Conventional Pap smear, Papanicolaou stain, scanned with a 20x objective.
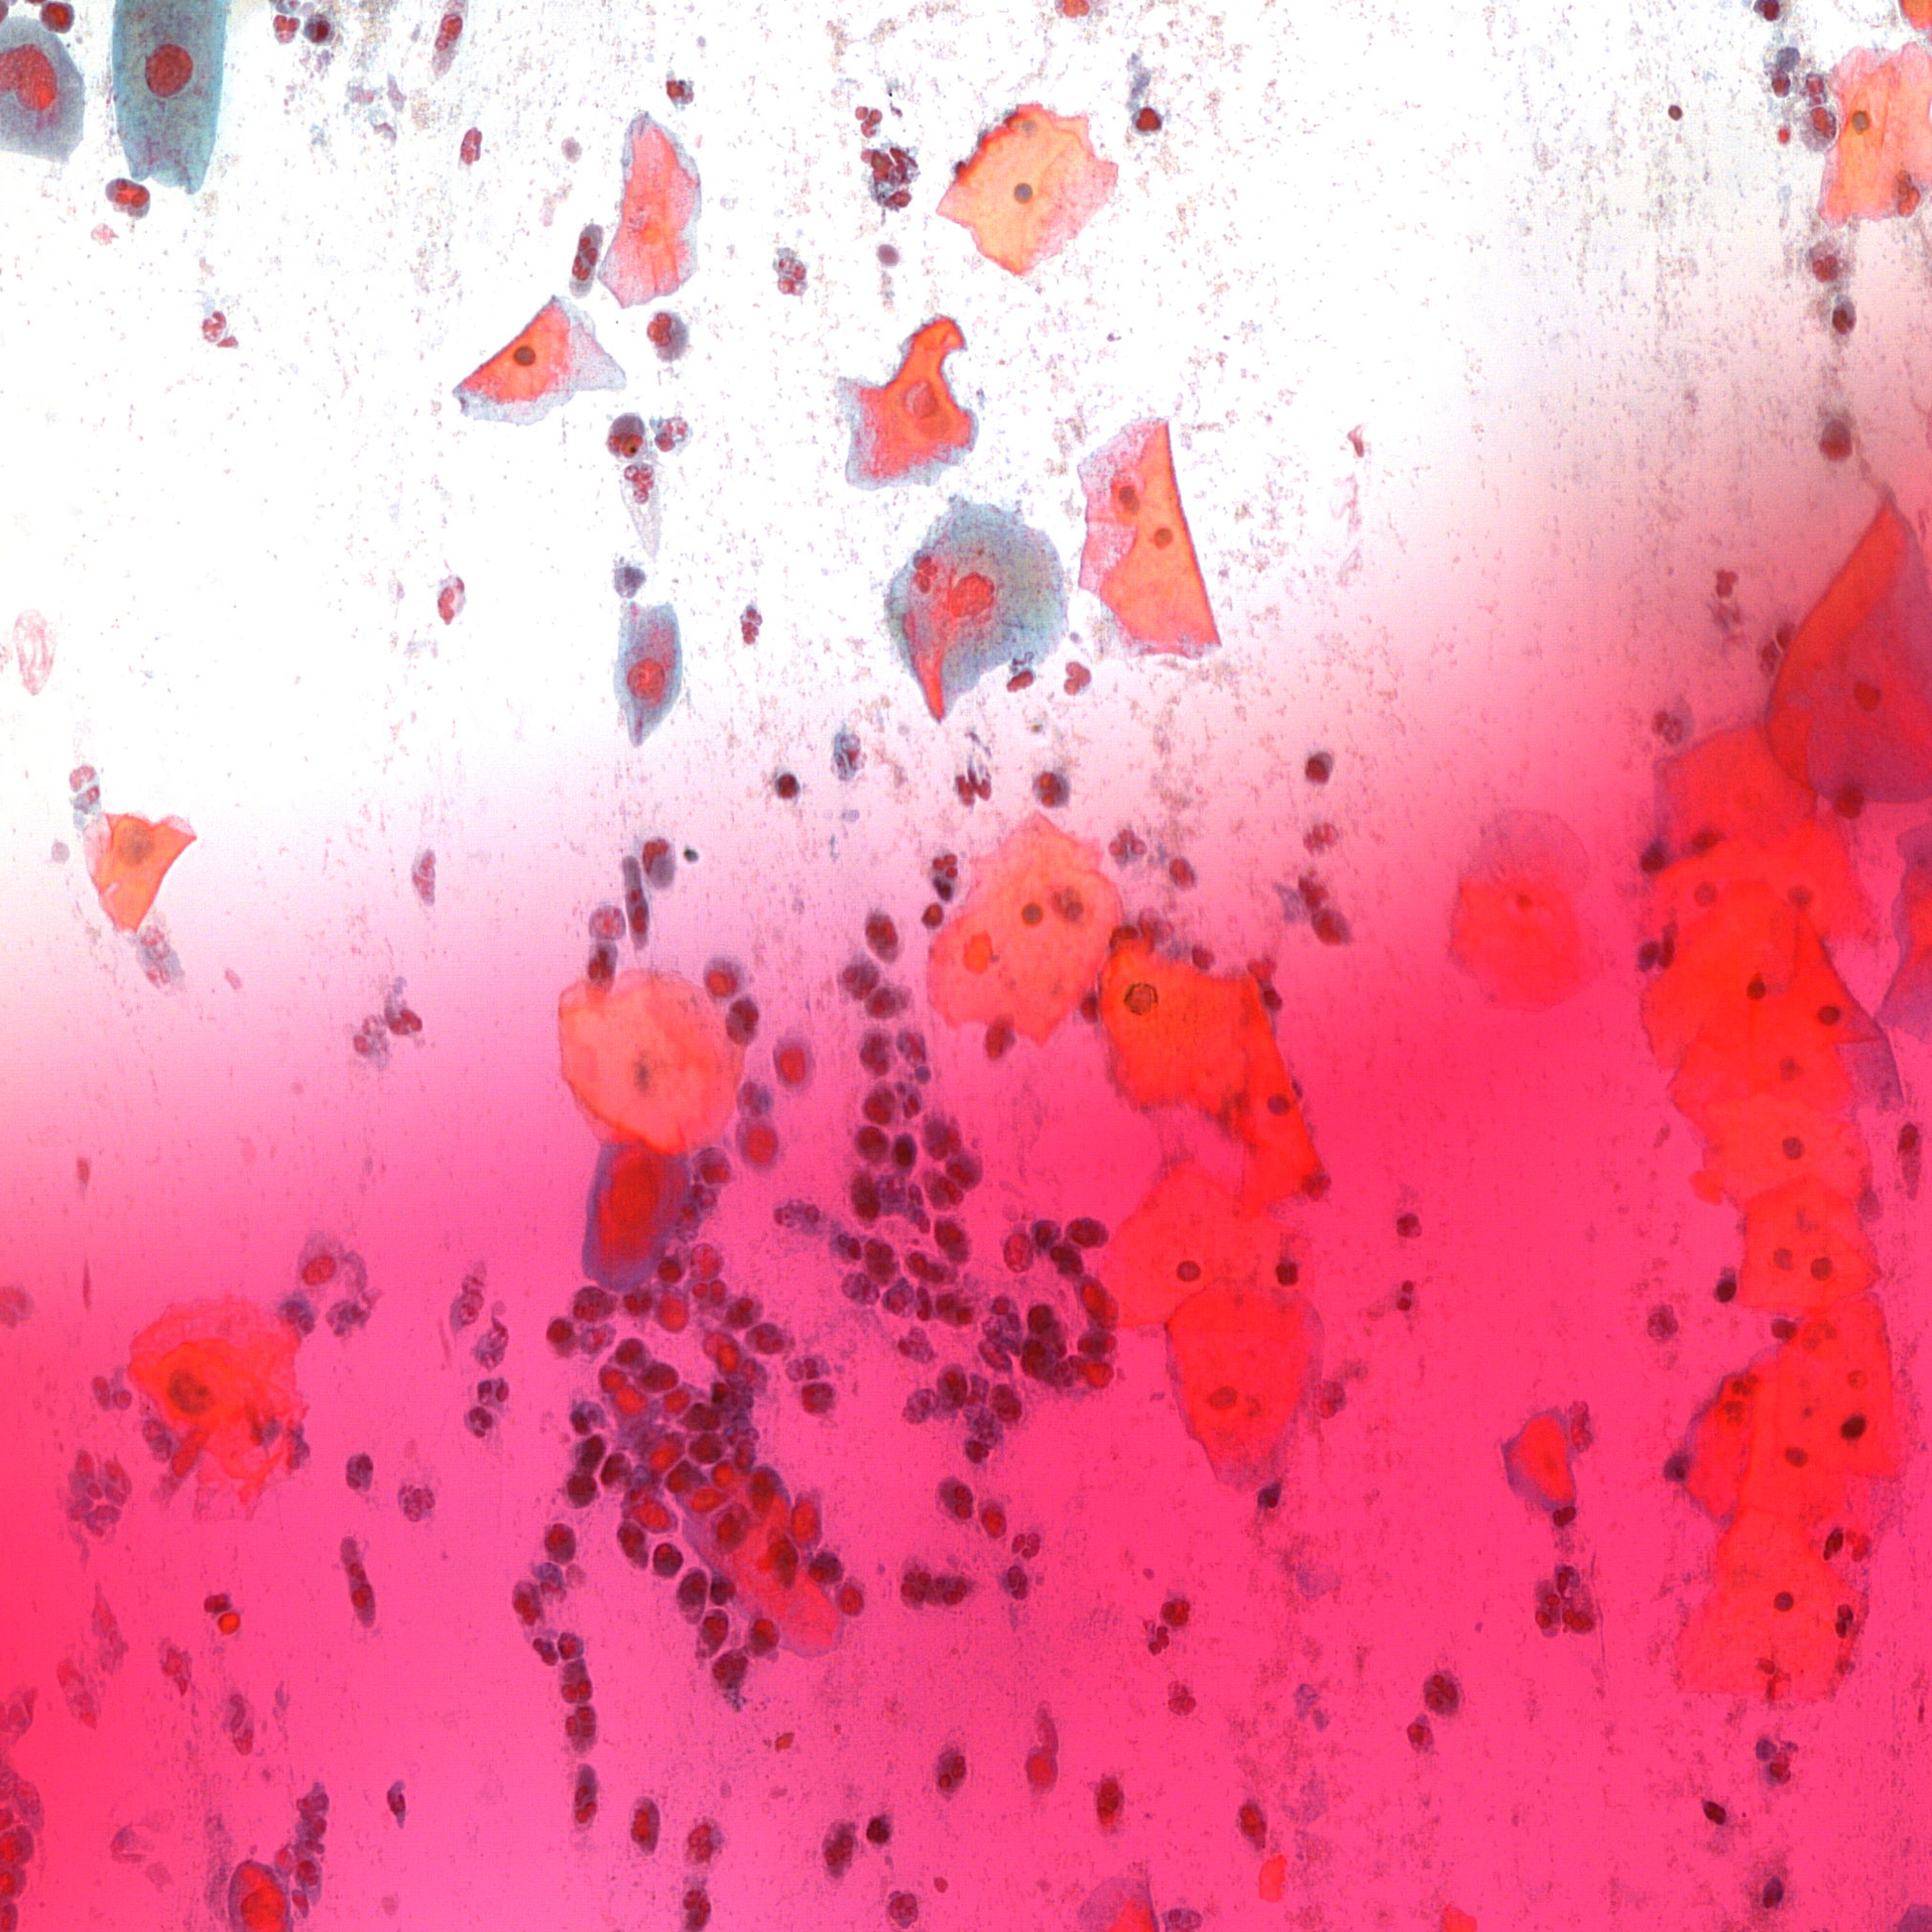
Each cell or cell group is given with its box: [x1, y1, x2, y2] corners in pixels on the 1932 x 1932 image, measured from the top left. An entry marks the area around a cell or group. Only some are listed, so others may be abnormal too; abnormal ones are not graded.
- [33, 0, 317, 164]: abnormal epithelial cells